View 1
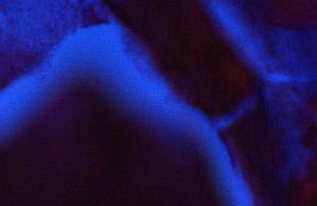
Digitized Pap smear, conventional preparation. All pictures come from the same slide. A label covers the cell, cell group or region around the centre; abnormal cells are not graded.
Read as not suitable for evaluation.
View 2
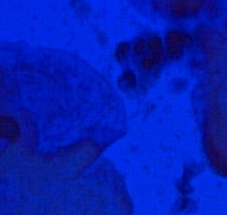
Read as not suitable for evaluation.
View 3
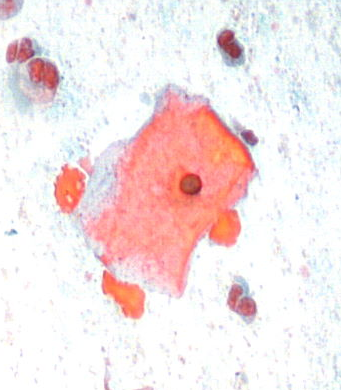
Seen here: no epithelial abnormality (NILM).
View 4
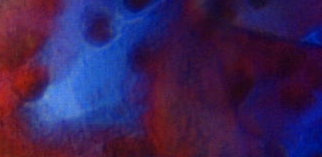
Read as not suitable for evaluation.
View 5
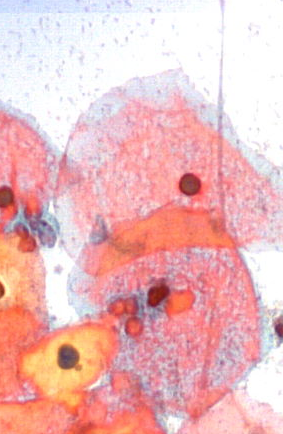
Read as no epithelial abnormality (NILM).